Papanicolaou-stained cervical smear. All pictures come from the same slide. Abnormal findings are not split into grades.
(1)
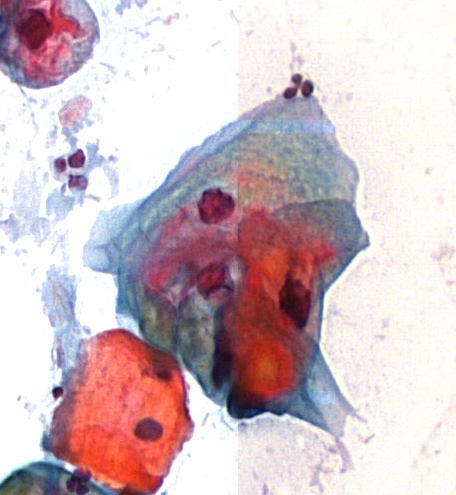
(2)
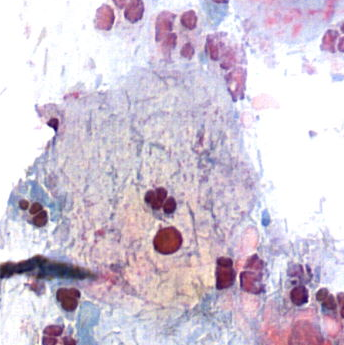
Image 1: normal cells (NILM)
Image 2: normal cells (NILM)